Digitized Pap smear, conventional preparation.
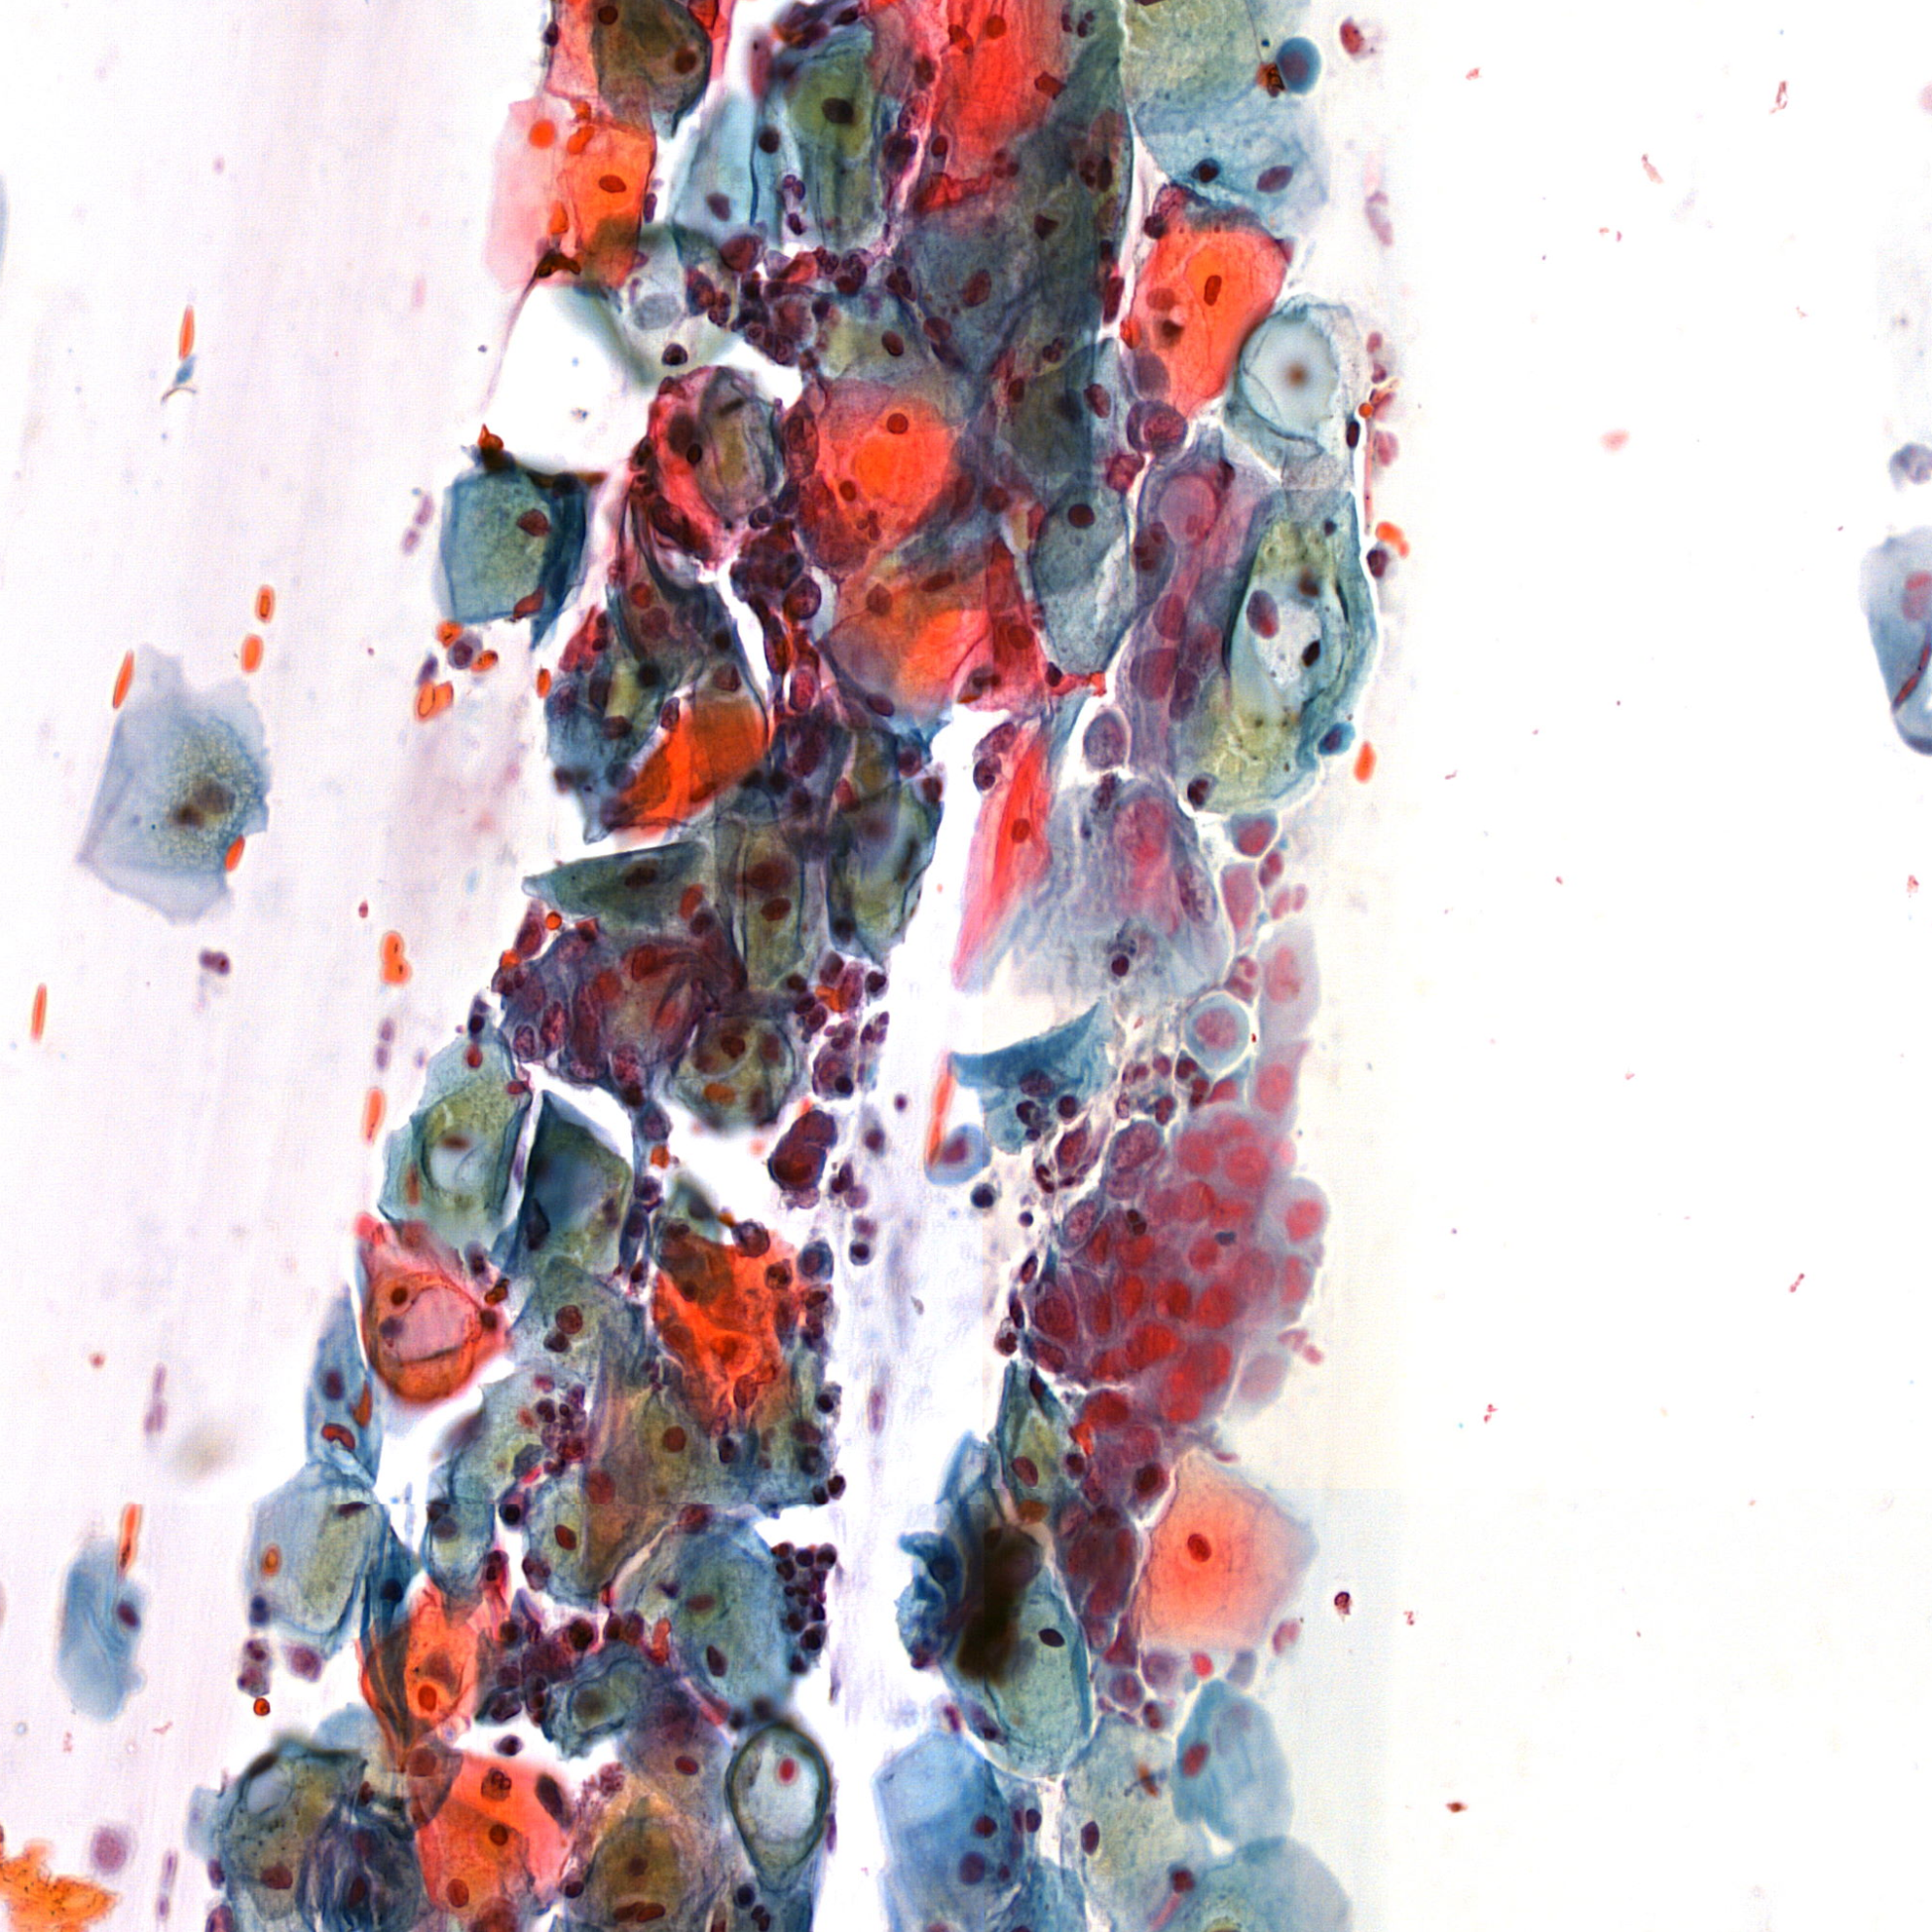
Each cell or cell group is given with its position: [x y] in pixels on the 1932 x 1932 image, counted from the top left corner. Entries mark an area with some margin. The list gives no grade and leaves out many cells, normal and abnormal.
1. Normal cells (NILM): [514 539]
2. Epithelial cell abnormality: [1161 1175]
3. Epithelial cell abnormality: [1153 1299]
4. Normal cells (NILM): [707 1372]
5. Normal cells (NILM): [623 1512]
6. Normal cells (NILM): [976 1801]